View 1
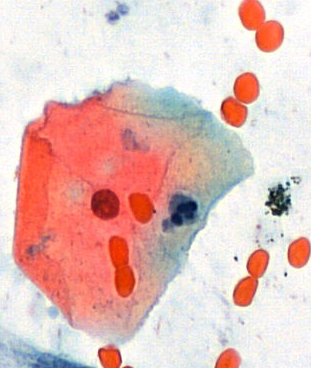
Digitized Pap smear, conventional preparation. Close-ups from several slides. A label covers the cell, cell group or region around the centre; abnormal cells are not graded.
Interpretation: normal cells (NILM).
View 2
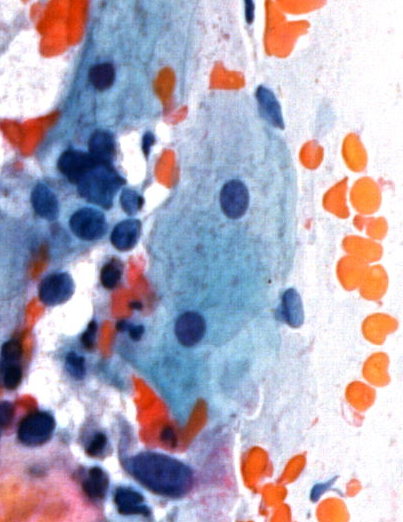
Classified as normal cells (NILM).
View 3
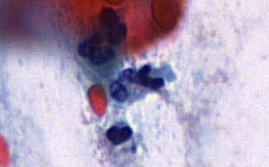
Interpretation: unsuitable for assessment.
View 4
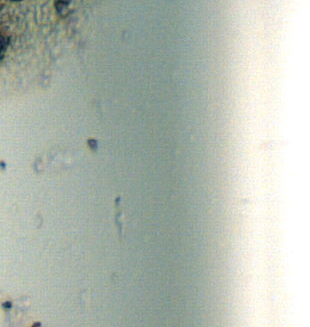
Read as unsuitable for assessment.
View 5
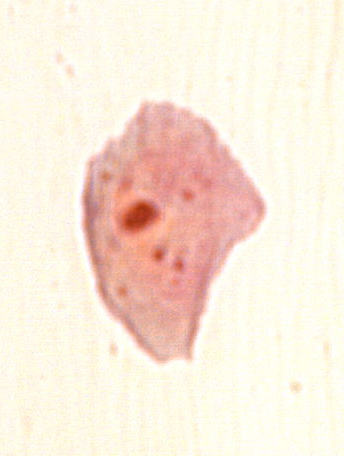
Unsuitable for assessment.